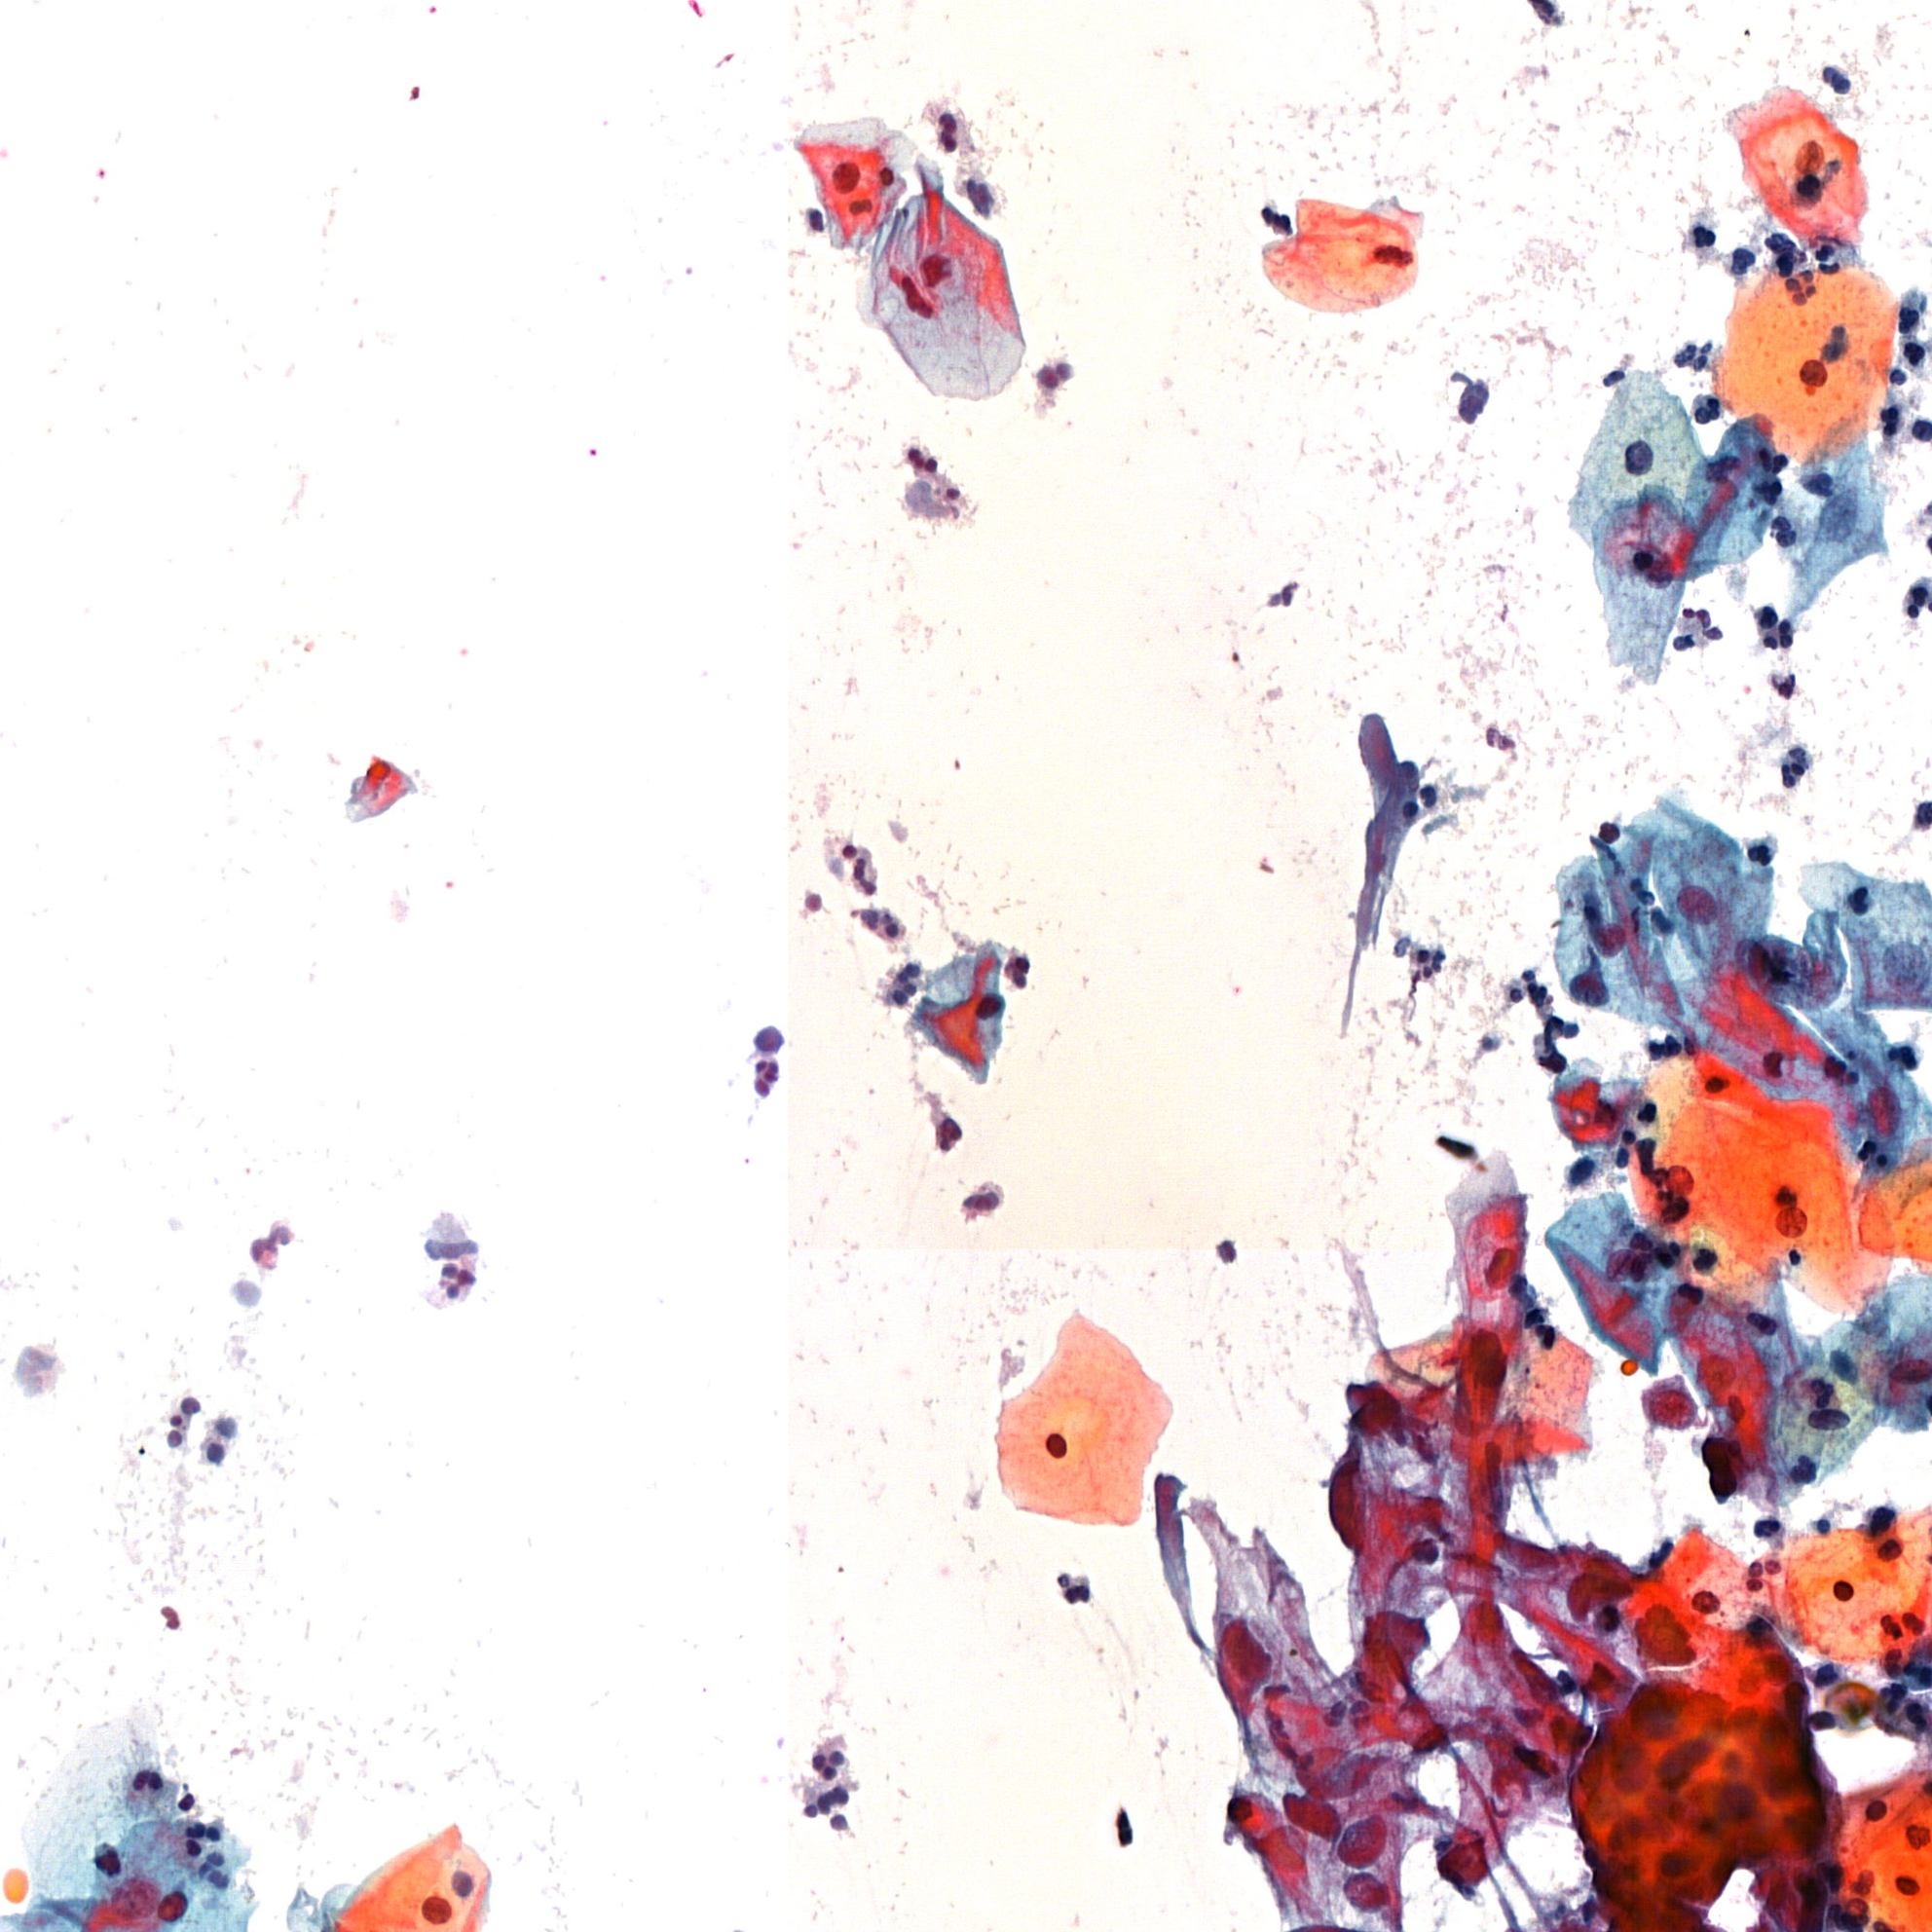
Cervical cytology (conventional smear), Papanicolaou stain.
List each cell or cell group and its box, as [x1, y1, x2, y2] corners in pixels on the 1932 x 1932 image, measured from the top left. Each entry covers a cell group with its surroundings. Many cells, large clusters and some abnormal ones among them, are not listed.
Normal, NILM: [780, 120, 1117, 484]; [1484, 288, 1876, 760]